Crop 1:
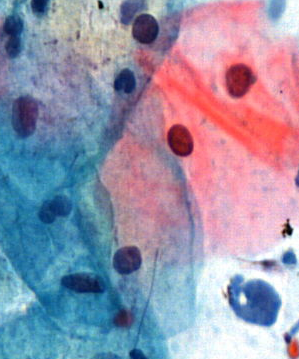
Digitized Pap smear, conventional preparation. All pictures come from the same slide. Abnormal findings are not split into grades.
Screening result: negative for intraepithelial lesion or malignancy (NILM)
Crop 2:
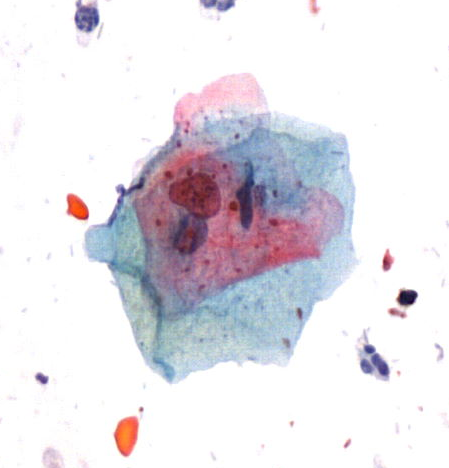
Screening result: negative for intraepithelial lesion or malignancy (NILM)
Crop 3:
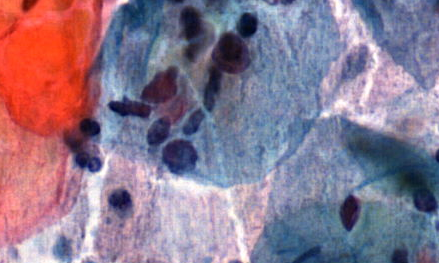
Screening result: negative for intraepithelial lesion or malignancy (NILM)